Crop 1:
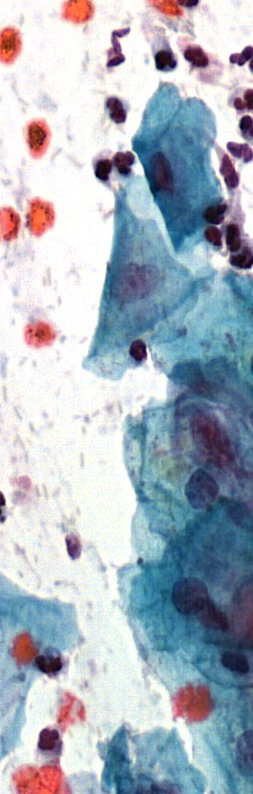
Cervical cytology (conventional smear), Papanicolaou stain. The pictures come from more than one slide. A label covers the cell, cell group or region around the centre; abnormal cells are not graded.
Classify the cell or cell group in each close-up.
Abnormal epithelial cells.
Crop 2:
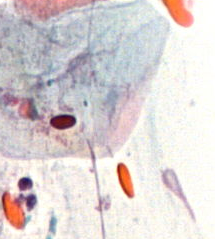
Seen here: normal, NILM.
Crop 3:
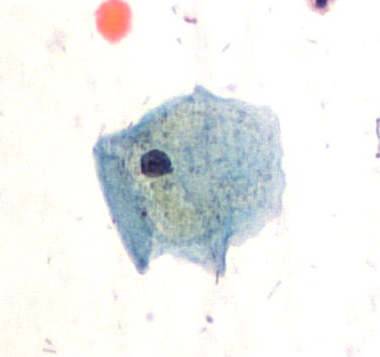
Interpretation: normal, NILM.
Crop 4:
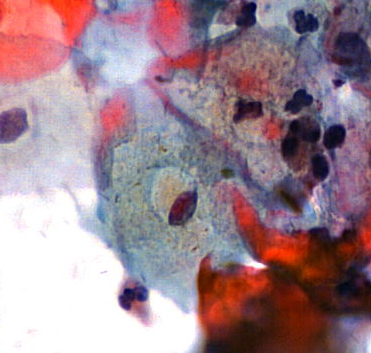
Normal, NILM.
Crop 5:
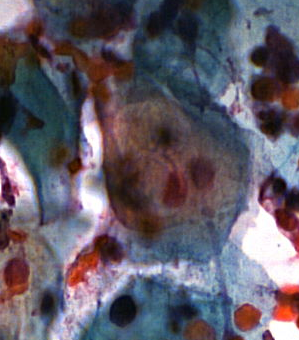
Seen here: normal, NILM.